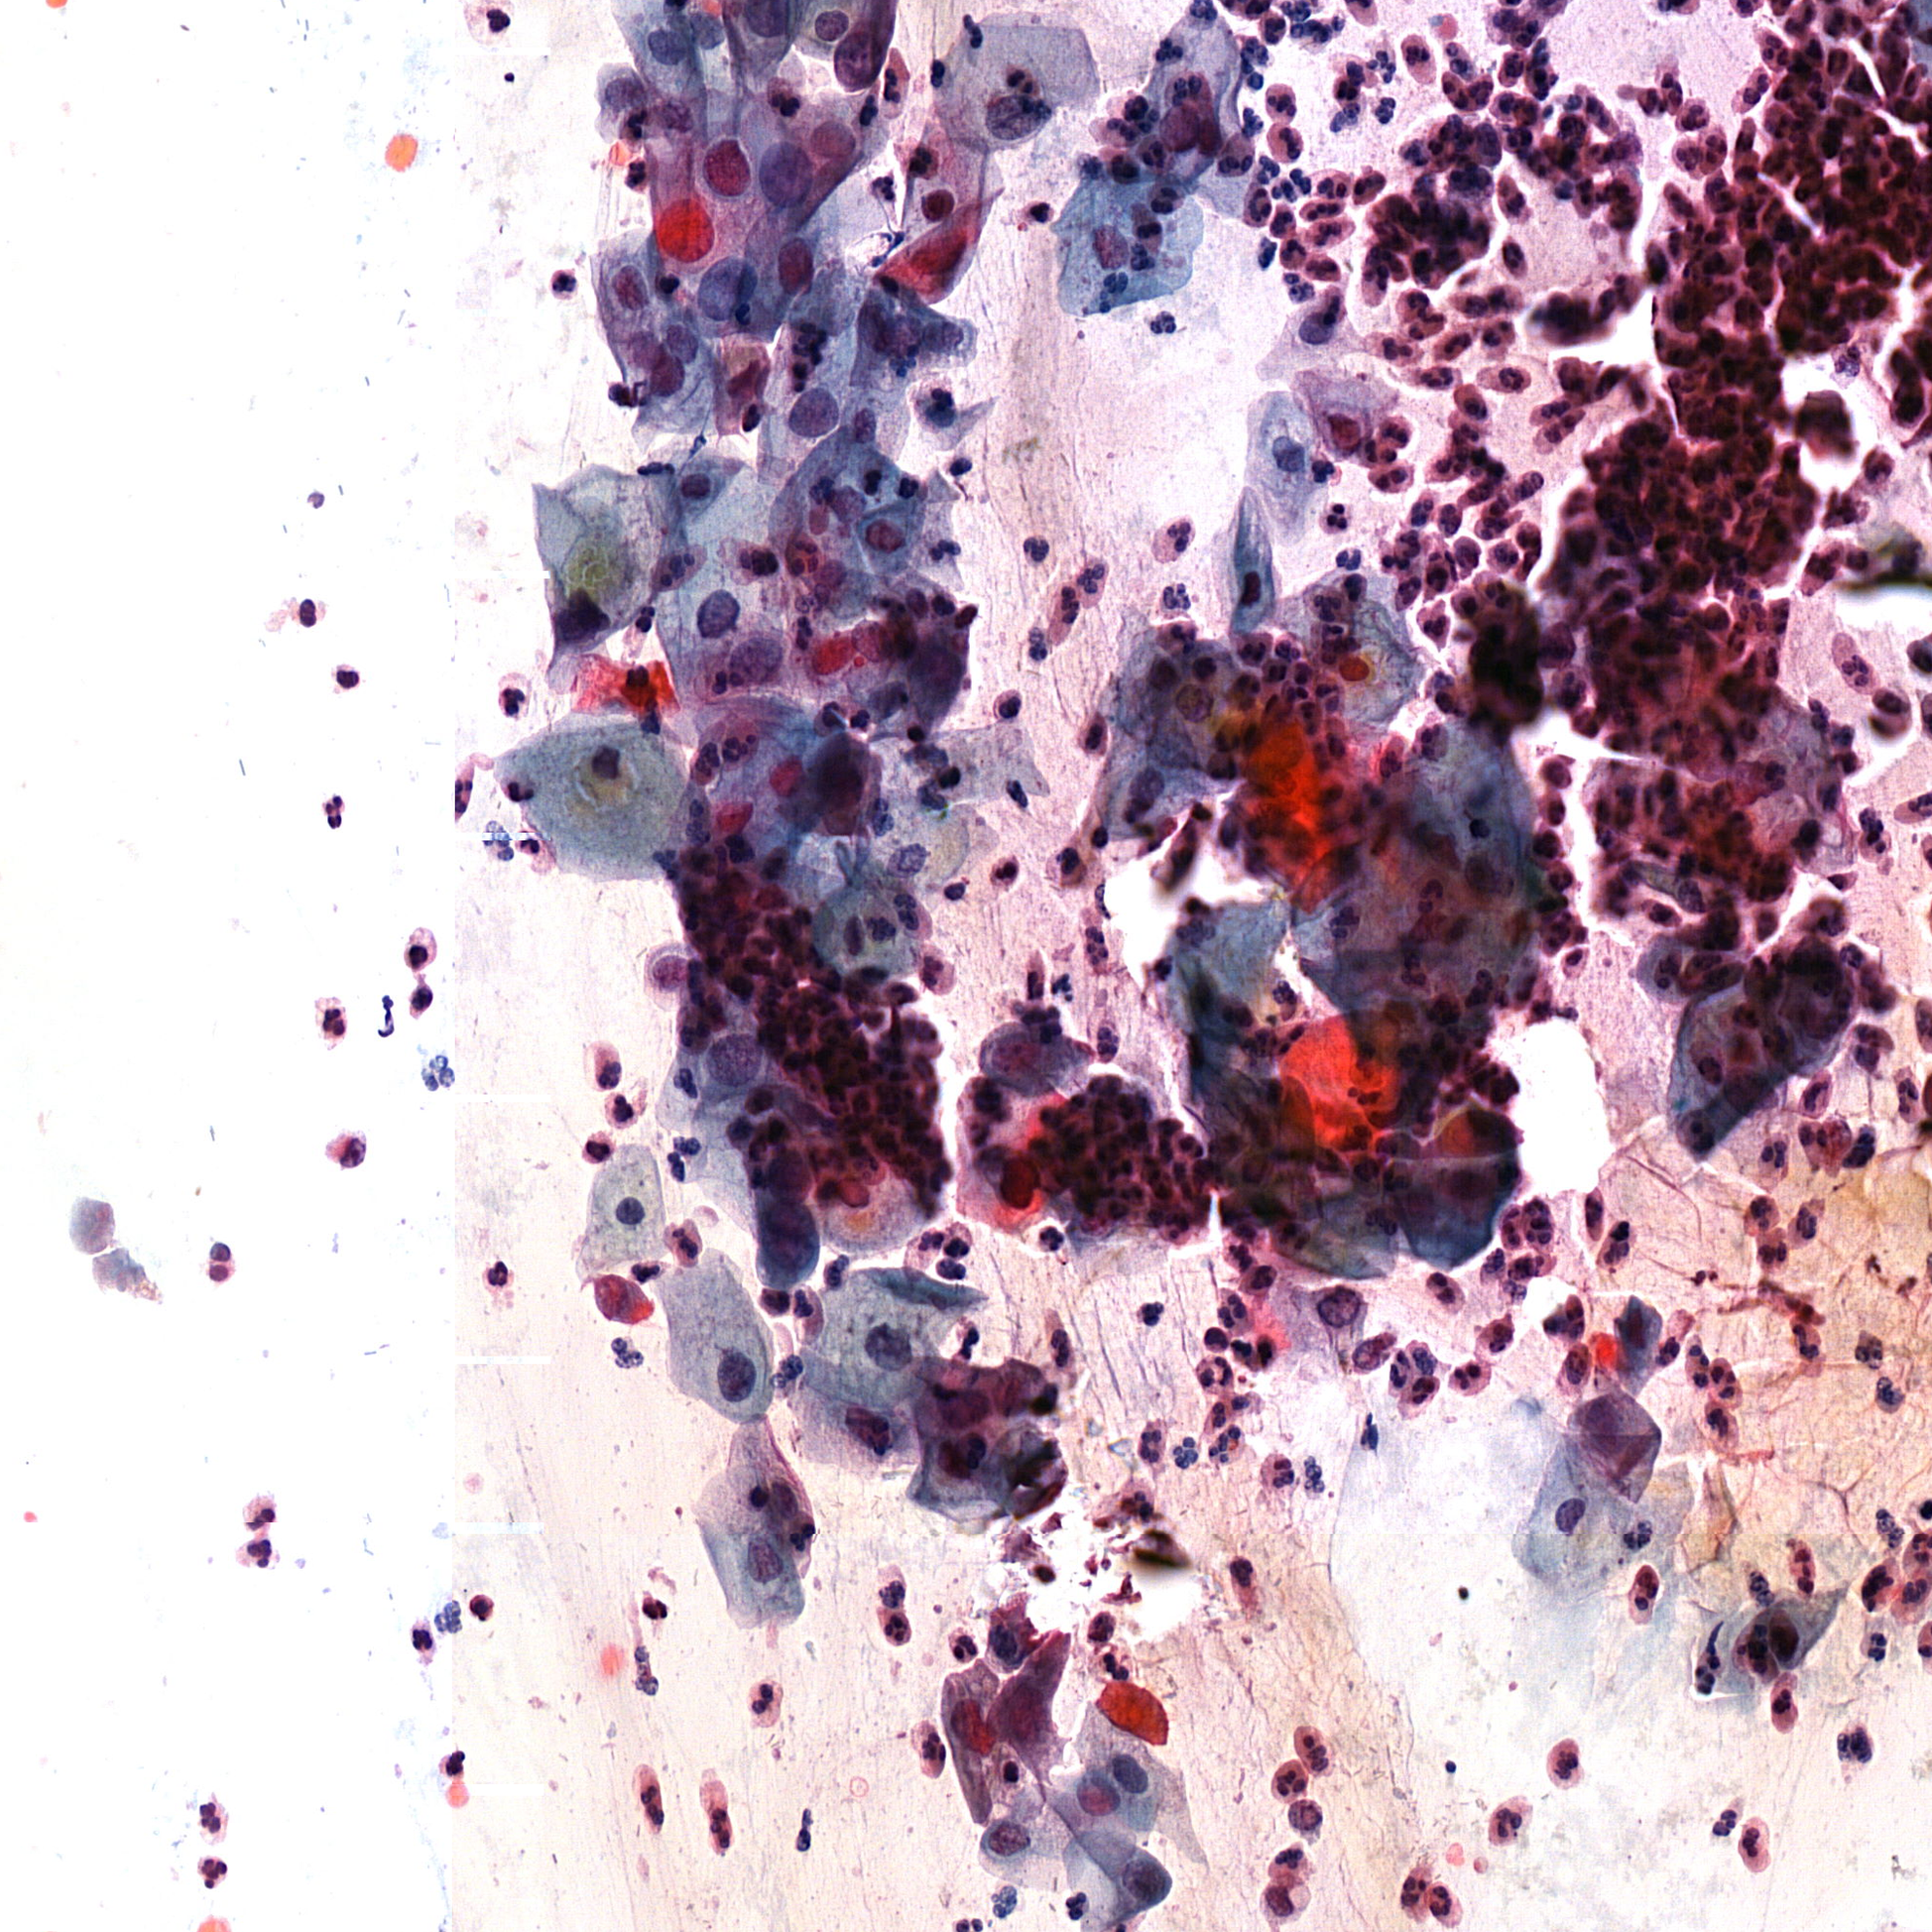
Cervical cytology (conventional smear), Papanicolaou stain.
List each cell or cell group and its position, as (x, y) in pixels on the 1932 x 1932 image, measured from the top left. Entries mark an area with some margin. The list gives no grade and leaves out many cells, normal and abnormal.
1. Epithelial cell abnormality: (671, 25)
2. Epithelial cell abnormality: (994, 133)
3. Epithelial cell abnormality: (1115, 221)
4. Normal cells (NILM): (1301, 798)
5. Not interpretable: (1674, 864)
6. Not interpretable: (1334, 1106)
7. Epithelial cell abnormality: (870, 1405)
8. Not interpretable: (1190, 1479)
9. Not interpretable: (660, 1578)
10. Epithelial cell abnormality: (1137, 1670)